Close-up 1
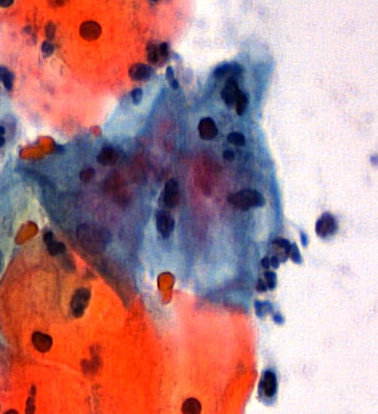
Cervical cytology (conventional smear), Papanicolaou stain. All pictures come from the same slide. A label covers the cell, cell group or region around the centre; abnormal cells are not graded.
{"screening_result": "normal cells (NILM)"}
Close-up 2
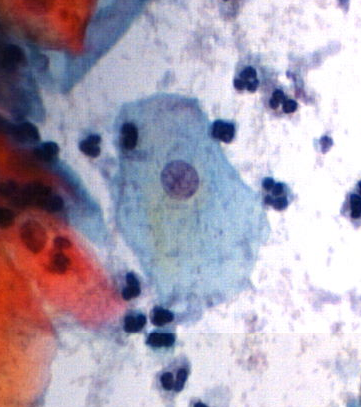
{"screening_result": "normal cells (NILM)"}
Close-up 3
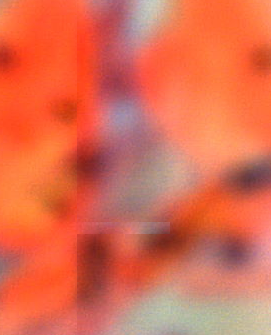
{"screening_result": "not interpretable"}